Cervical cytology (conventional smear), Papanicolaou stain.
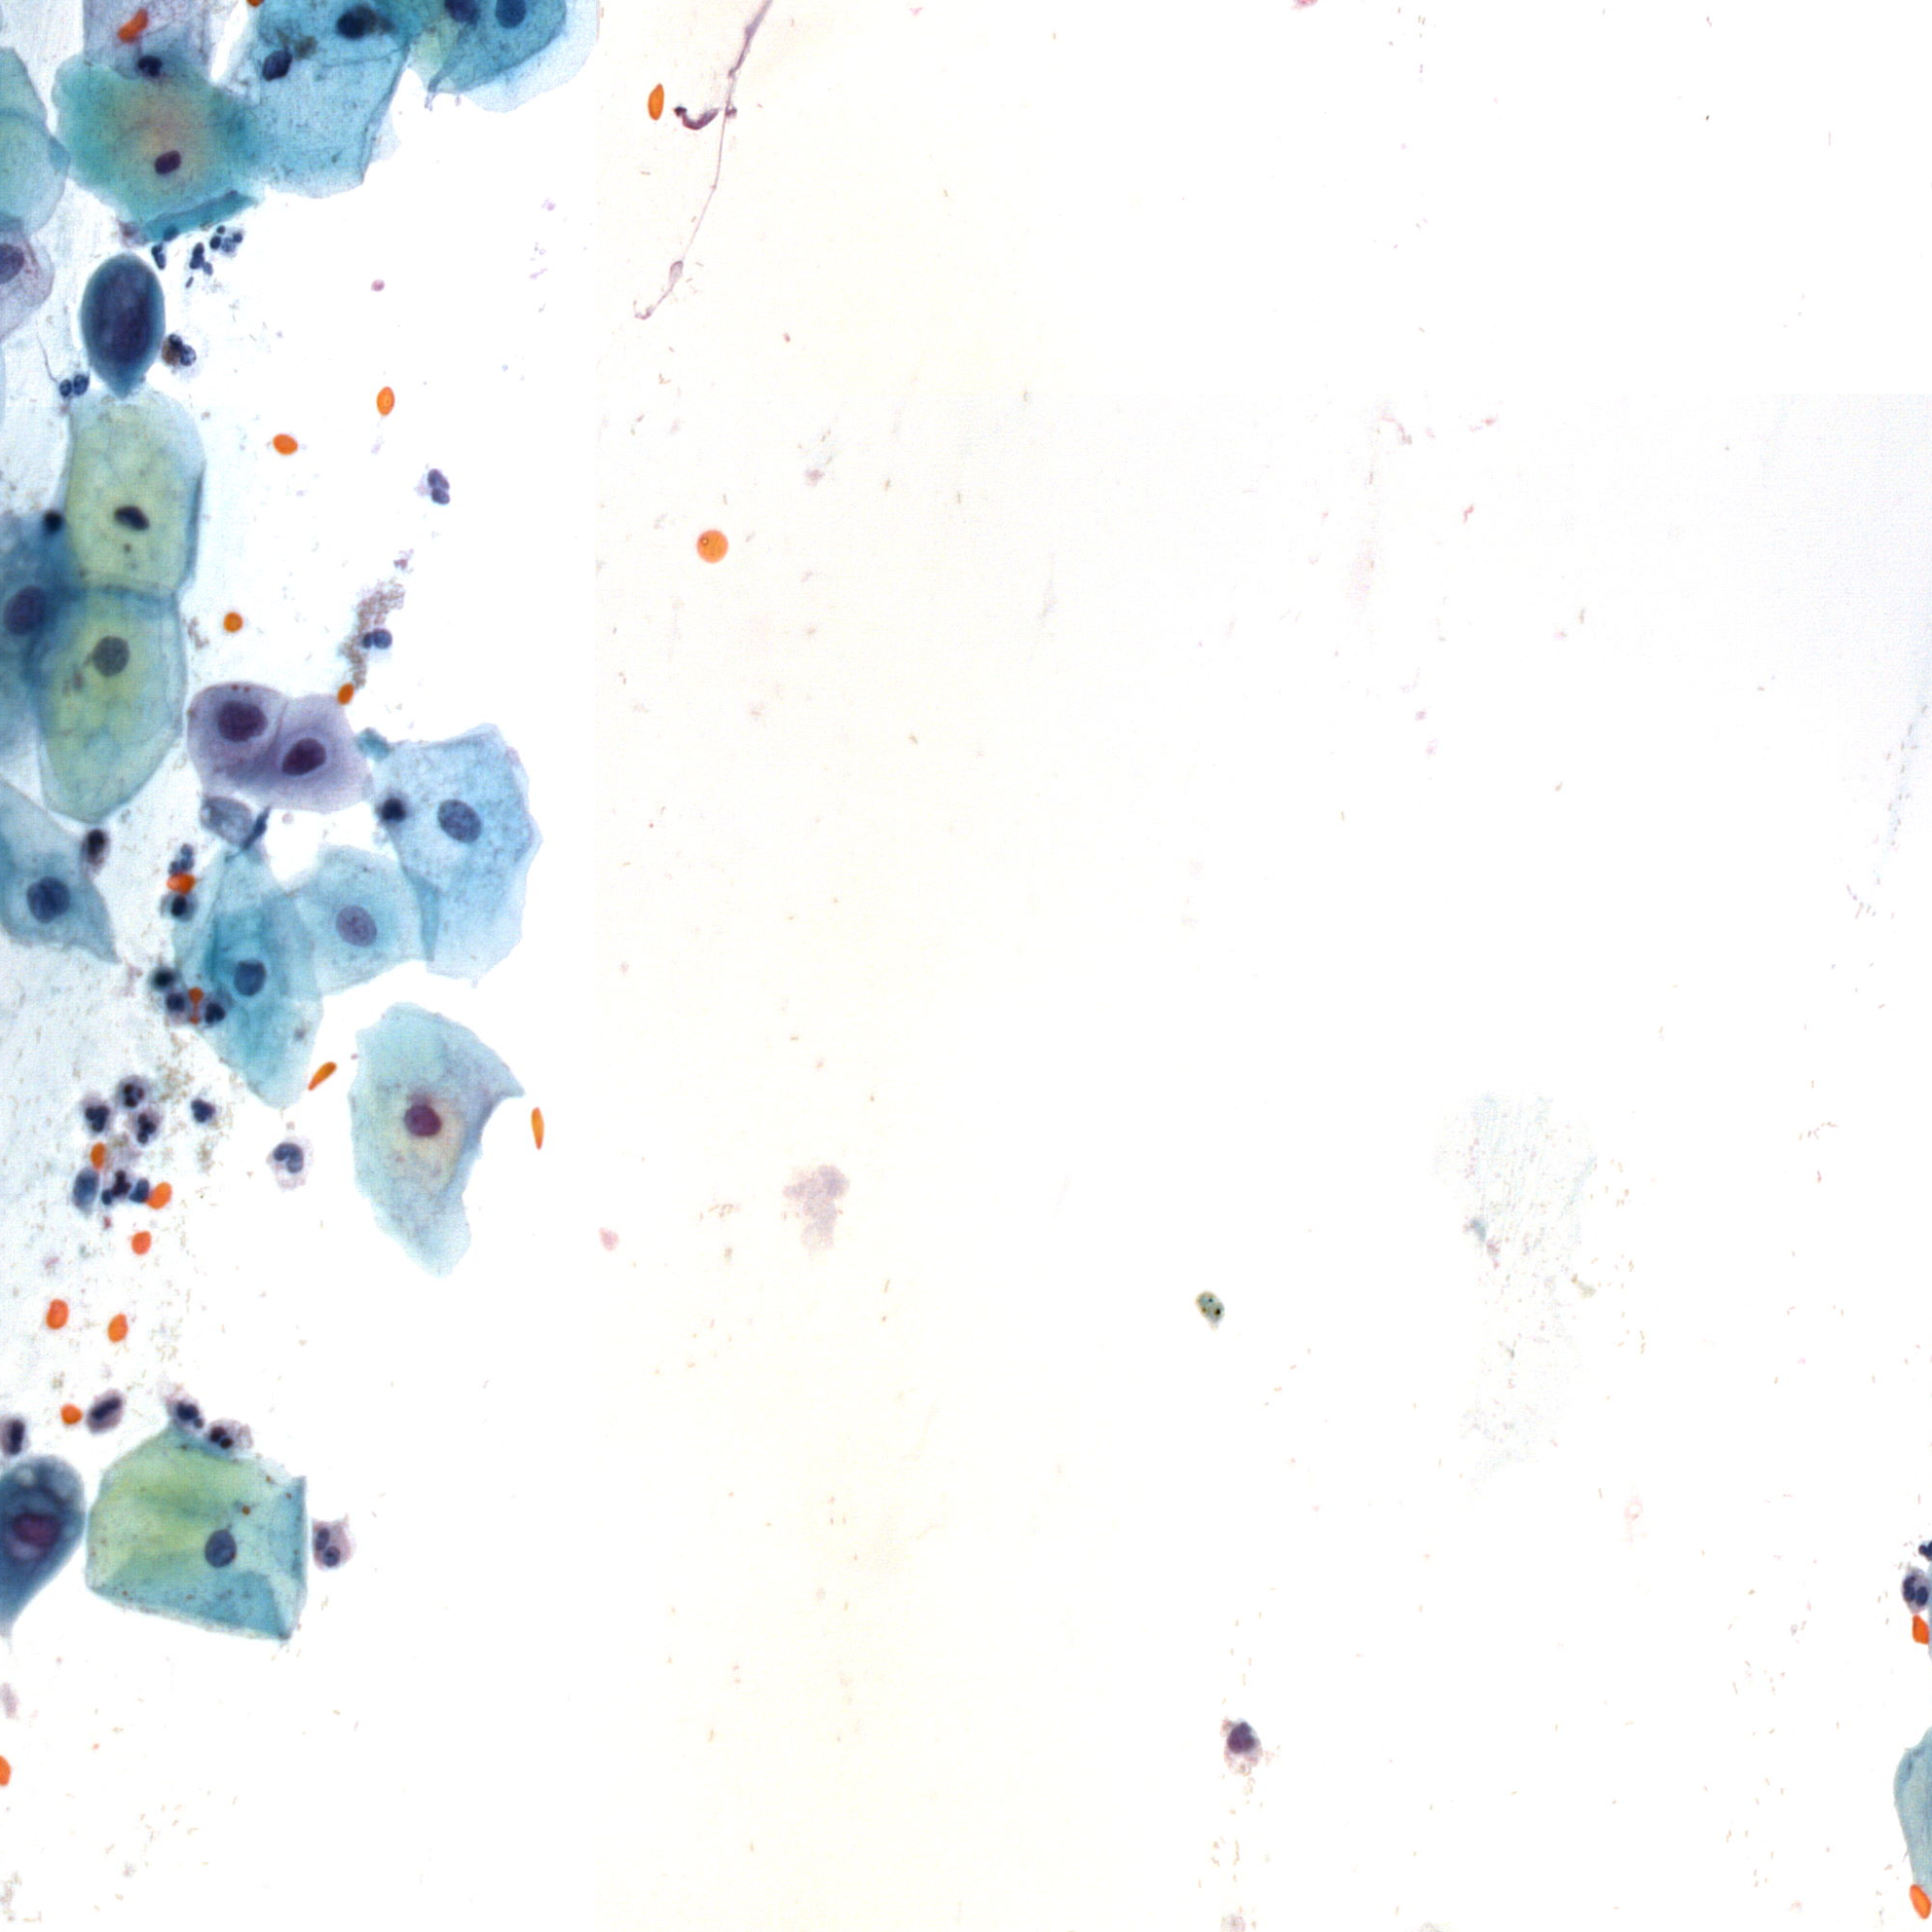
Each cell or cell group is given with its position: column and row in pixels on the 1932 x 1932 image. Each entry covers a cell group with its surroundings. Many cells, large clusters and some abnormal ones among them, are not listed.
- column 93, row 324: abnormal epithelial cells
- column 44, row 624: normal, NILM
- column 46, row 883: normal, NILM
- column 427, row 1133: normal, NILM
- column 208, row 1525: normal, NILM